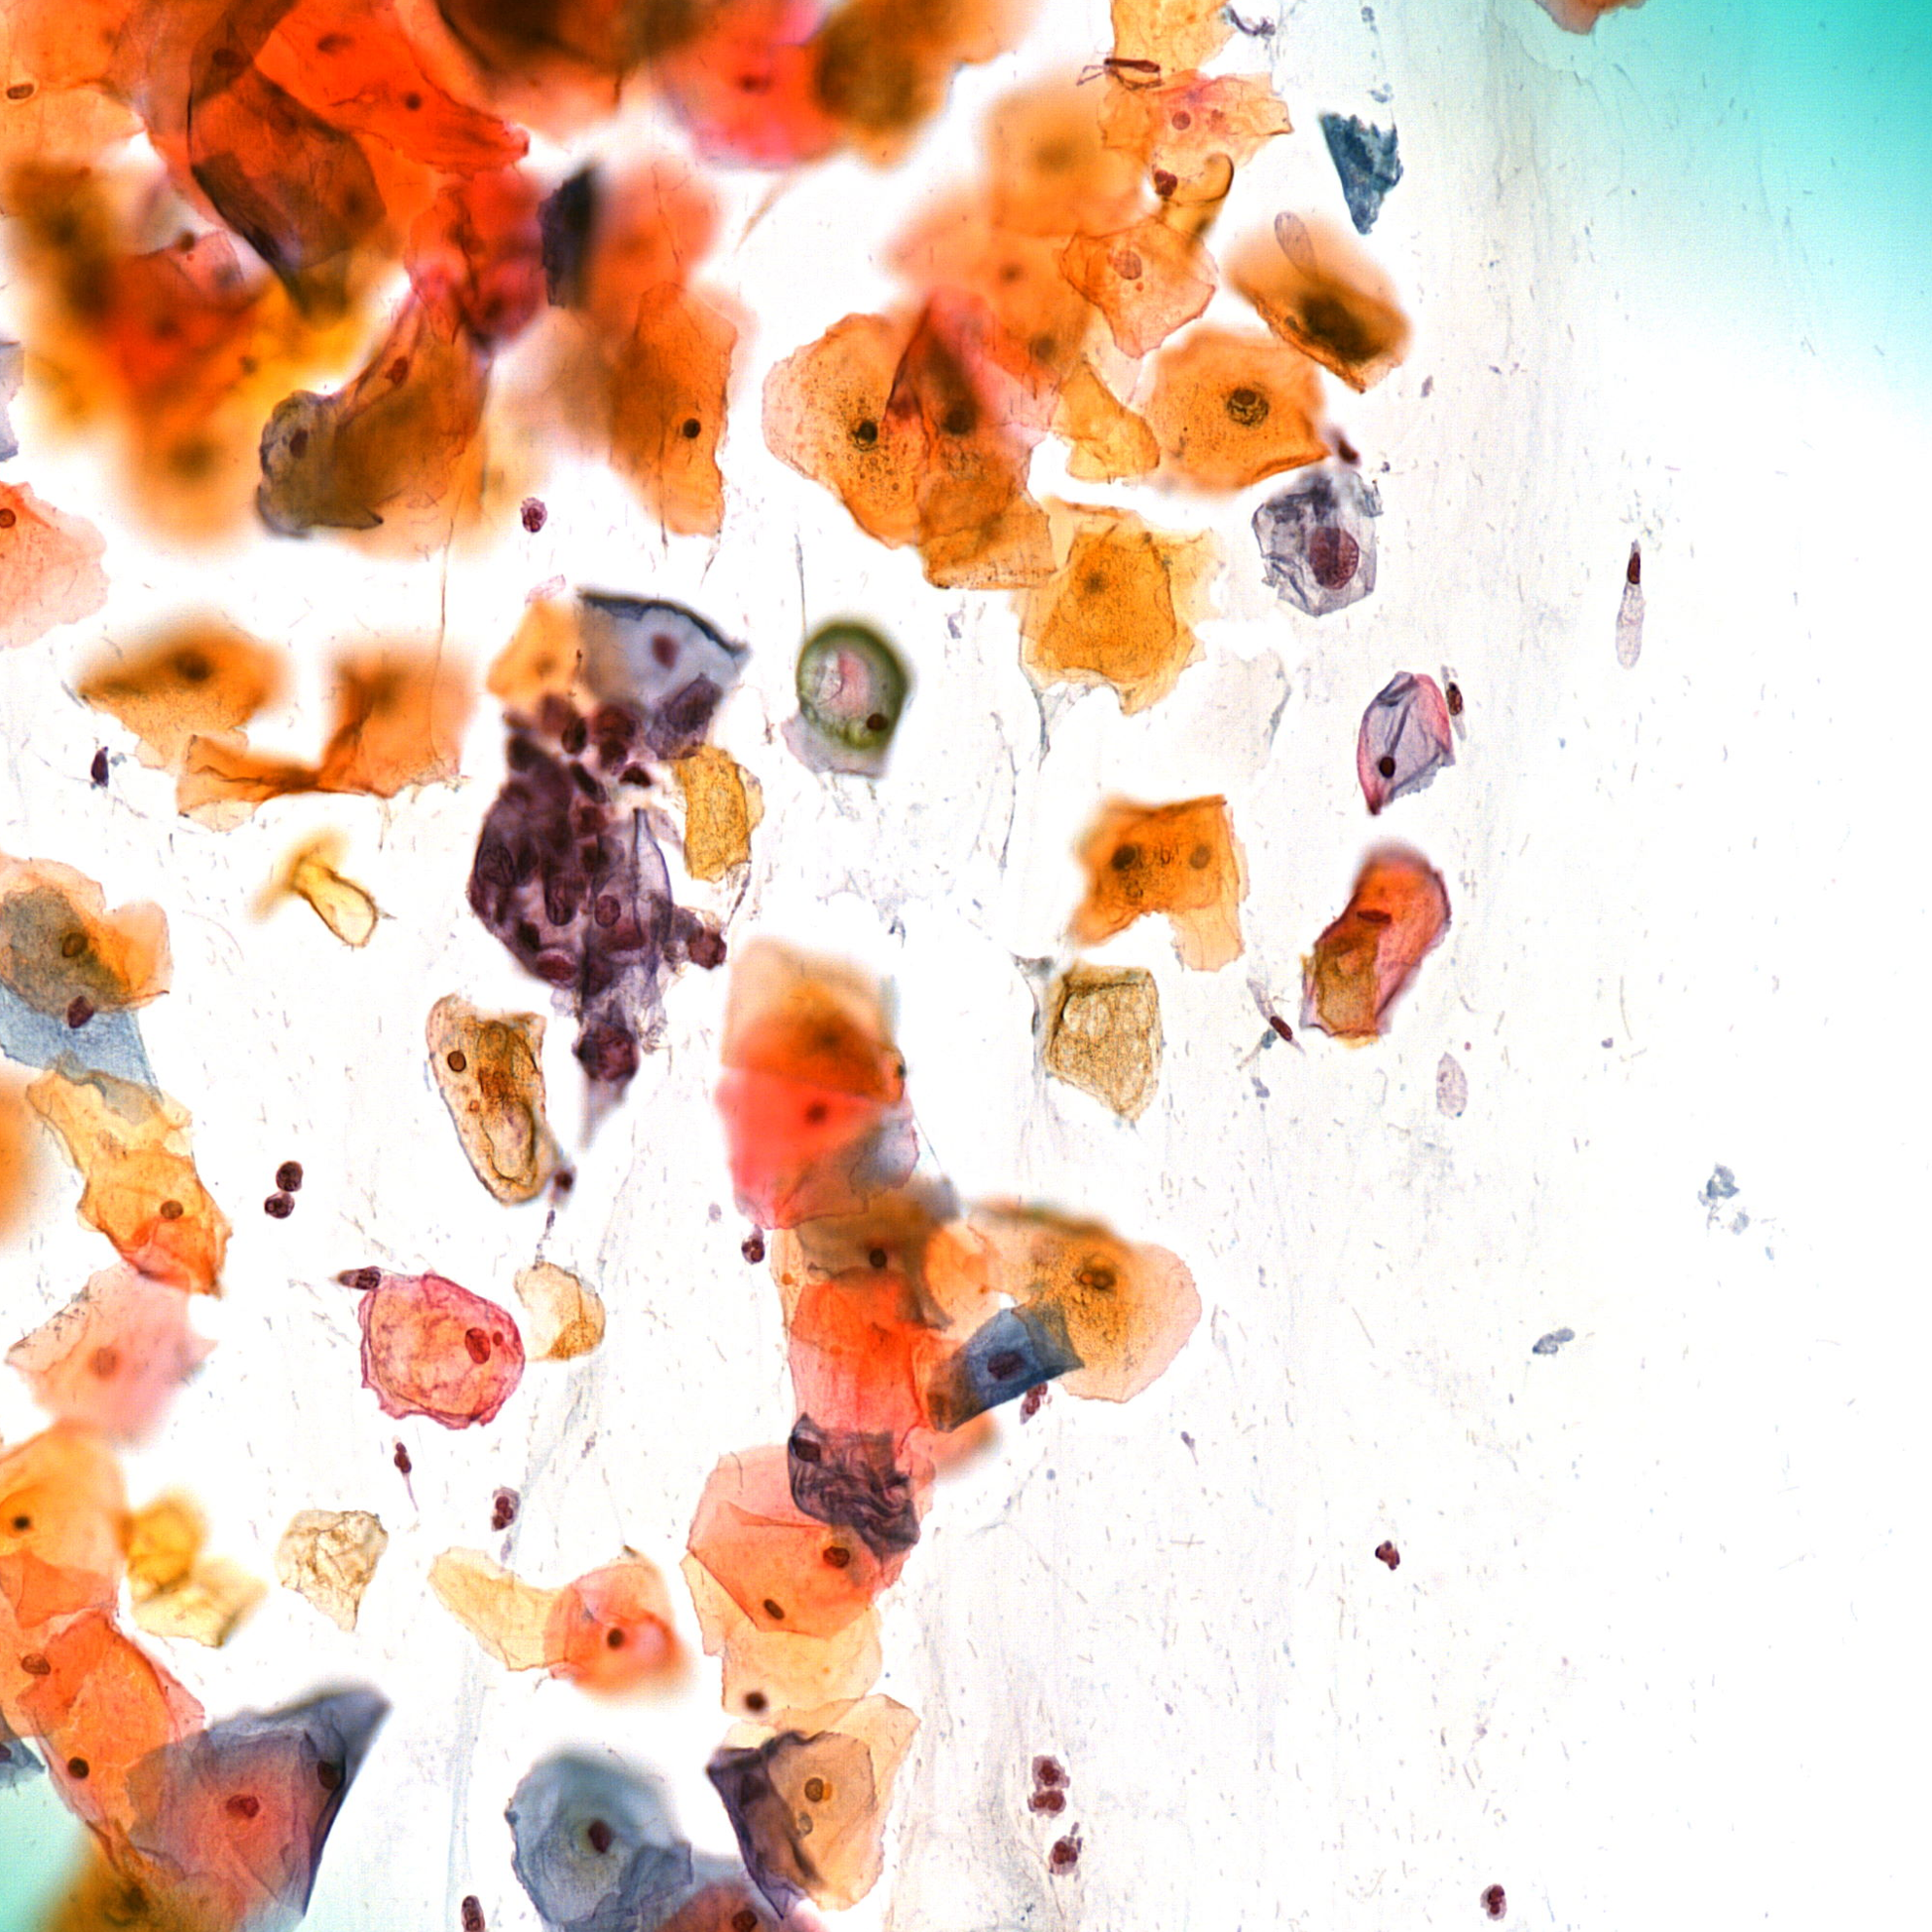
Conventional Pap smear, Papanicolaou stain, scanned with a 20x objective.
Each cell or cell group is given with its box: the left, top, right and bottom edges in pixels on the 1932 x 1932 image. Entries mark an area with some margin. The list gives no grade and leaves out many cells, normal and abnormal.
Abnormal cells (epithelial cell abnormality) at left=1176, top=401, right=1453, bottom=696
Normal, NILM at left=0, top=798, right=238, bottom=1181
Normal, NILM at left=48, top=1600, right=470, bottom=1931